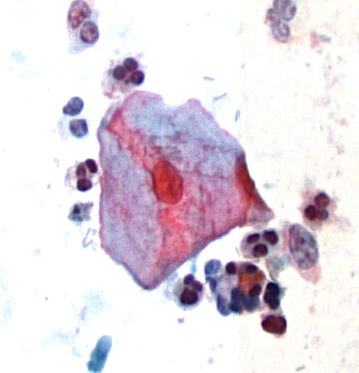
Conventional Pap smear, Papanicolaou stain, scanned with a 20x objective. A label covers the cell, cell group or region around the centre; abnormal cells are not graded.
{"screening_result": "normal cells (NILM)"}